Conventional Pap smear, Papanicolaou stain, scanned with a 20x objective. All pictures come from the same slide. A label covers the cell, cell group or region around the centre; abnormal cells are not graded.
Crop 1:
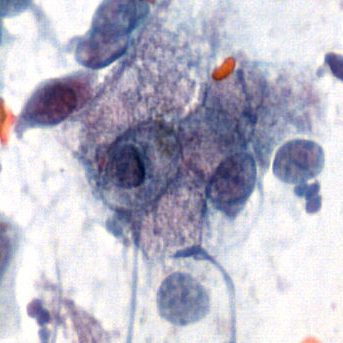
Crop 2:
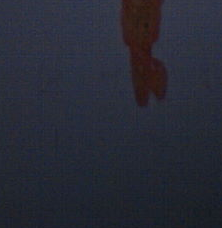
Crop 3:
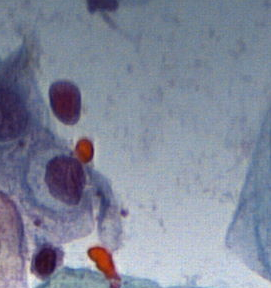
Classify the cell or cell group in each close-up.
Crop 1: normal, NILM
Crop 2: normal, NILM
Crop 3: abnormal cells (epithelial cell abnormality)